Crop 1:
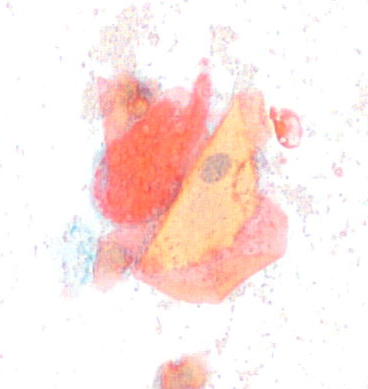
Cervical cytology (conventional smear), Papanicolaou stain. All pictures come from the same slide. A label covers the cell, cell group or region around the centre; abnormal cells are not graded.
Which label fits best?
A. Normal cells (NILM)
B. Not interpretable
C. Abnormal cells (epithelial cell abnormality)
A. Normal cells (NILM)
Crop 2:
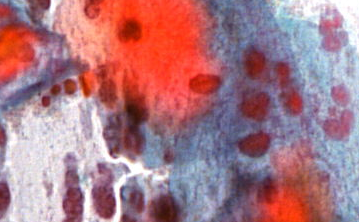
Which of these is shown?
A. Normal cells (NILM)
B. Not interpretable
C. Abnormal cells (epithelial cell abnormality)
A. Normal cells (NILM)